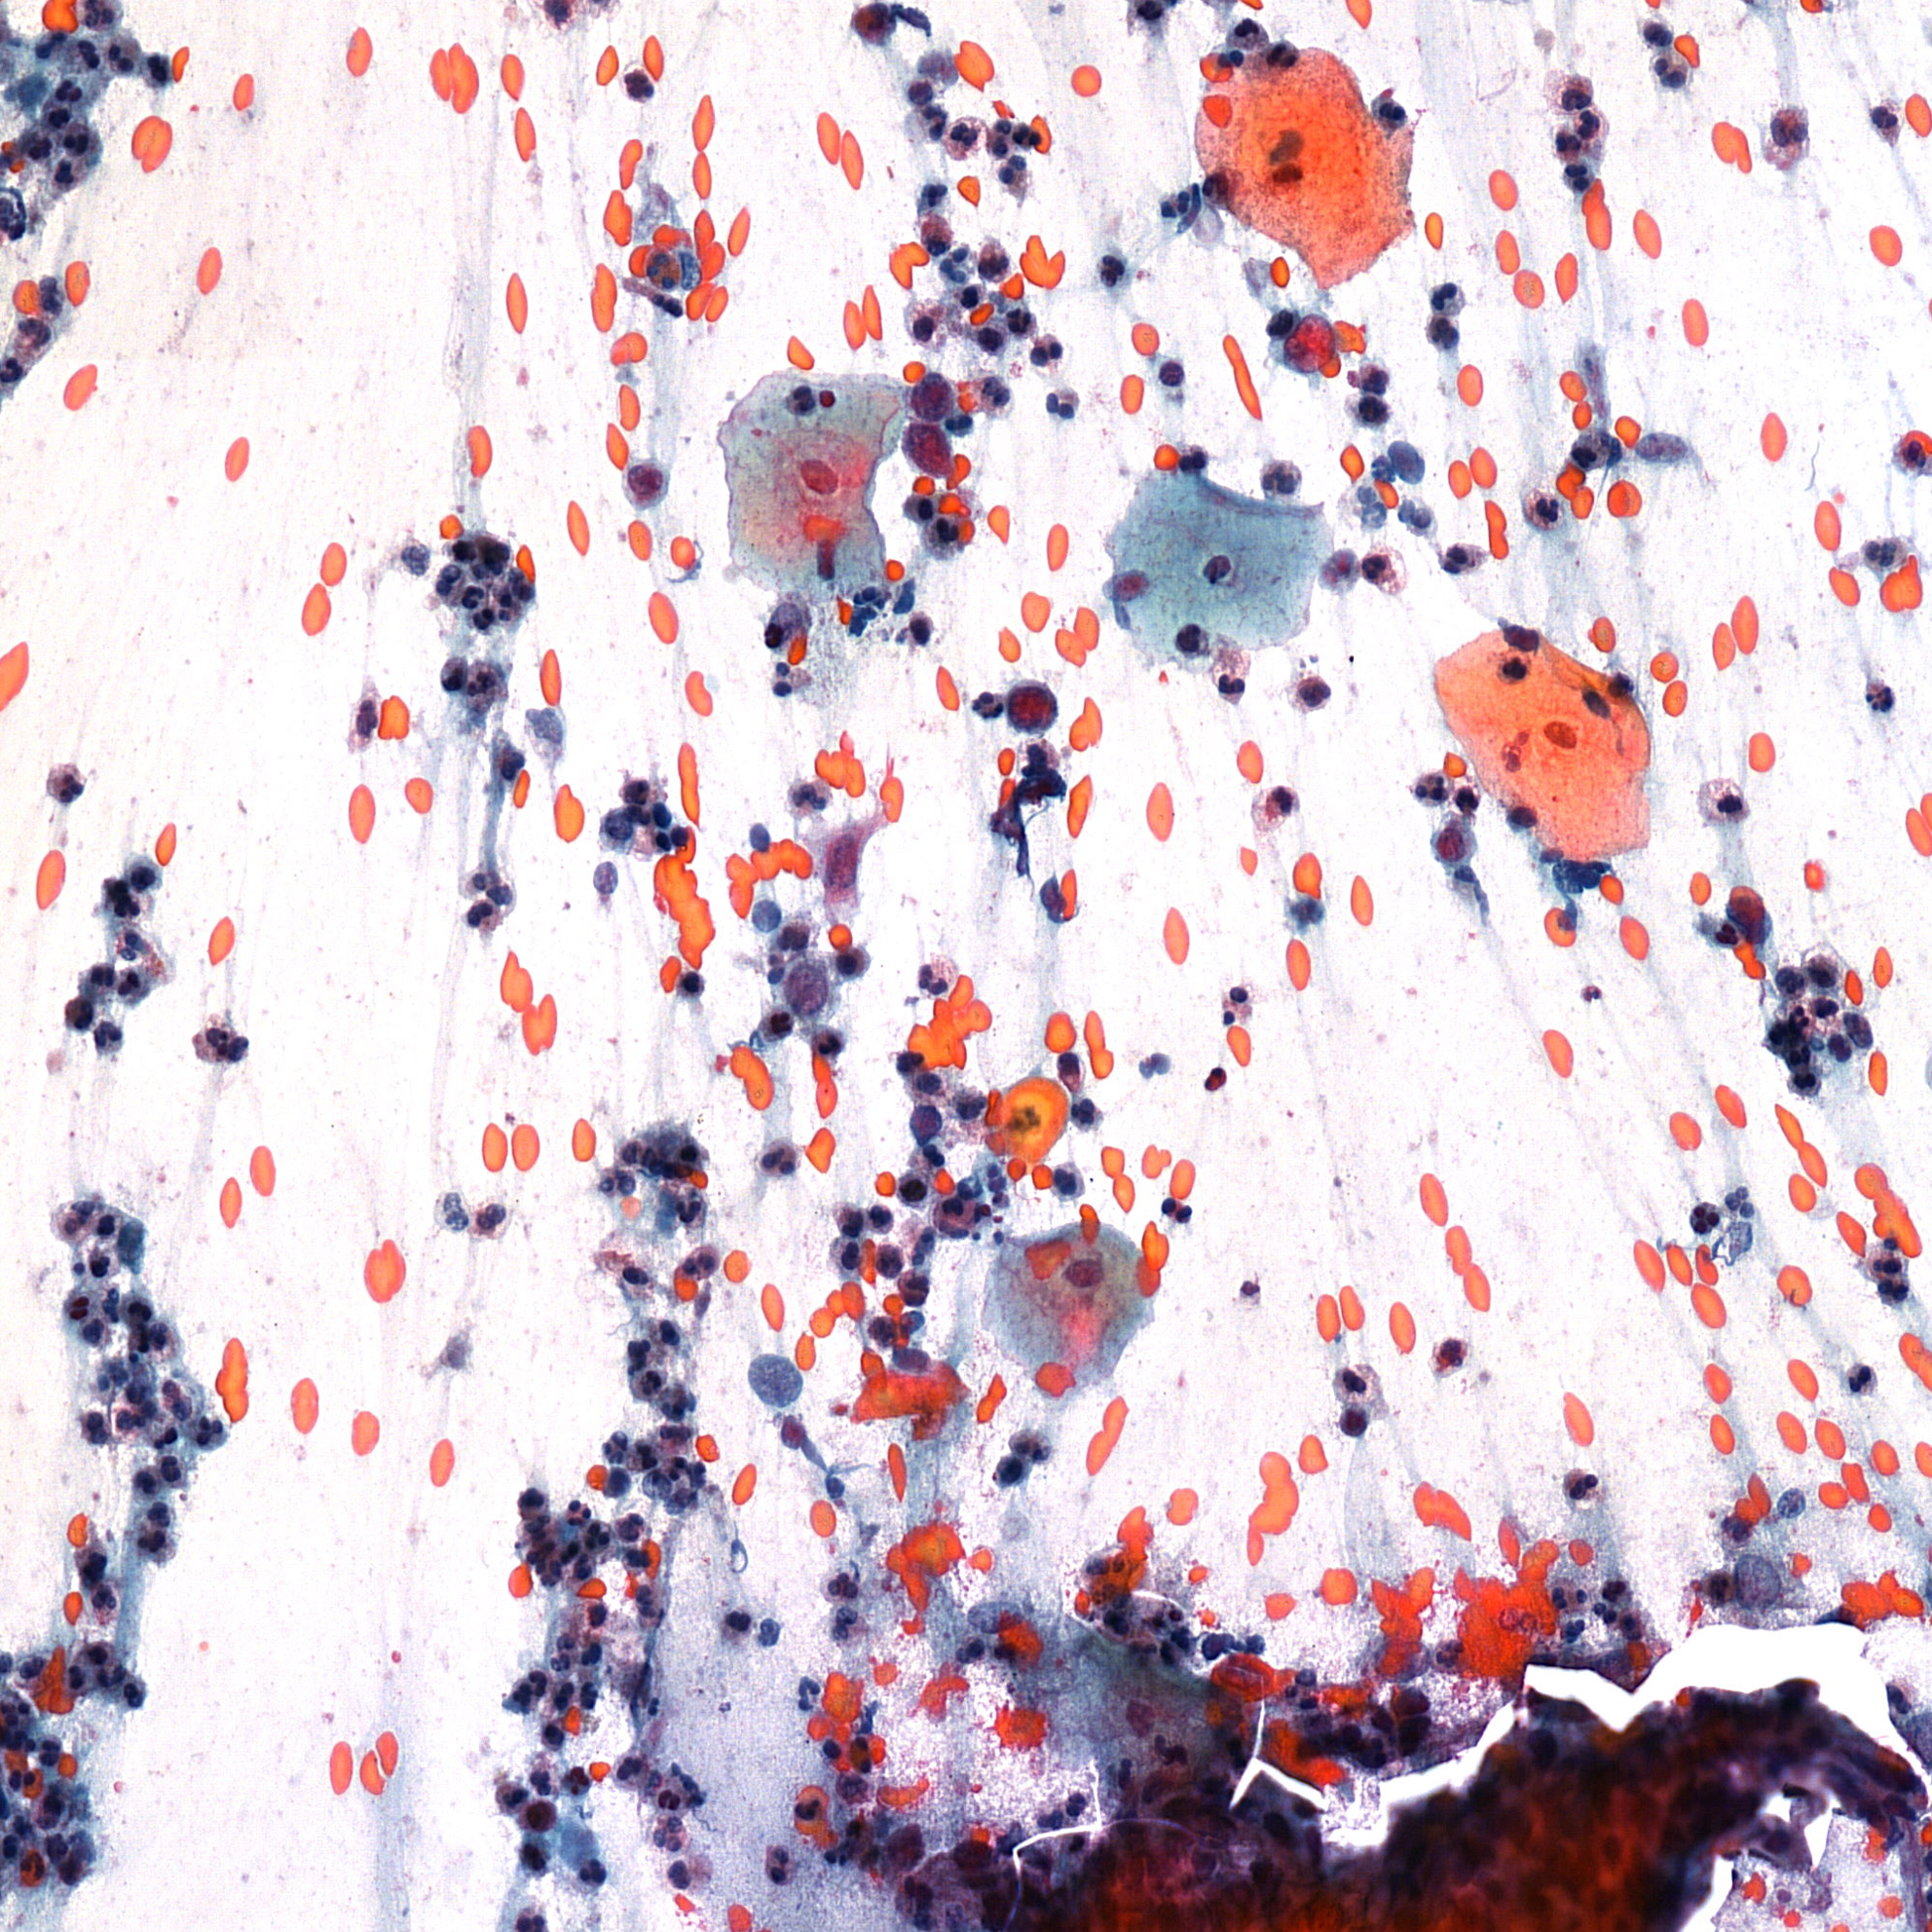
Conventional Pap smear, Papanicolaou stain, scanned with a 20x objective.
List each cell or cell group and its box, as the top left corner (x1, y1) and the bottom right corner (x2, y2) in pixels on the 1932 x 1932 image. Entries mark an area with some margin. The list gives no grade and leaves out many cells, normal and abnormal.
Negative for intraepithelial lesion or malignancy (NILM) at x1=1018, y1=374, x2=1415, y2=759